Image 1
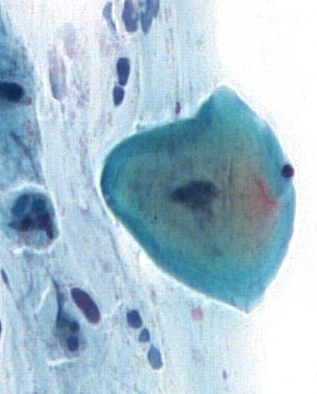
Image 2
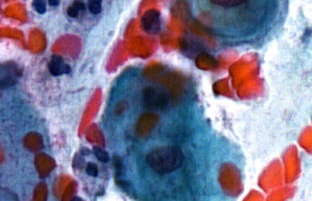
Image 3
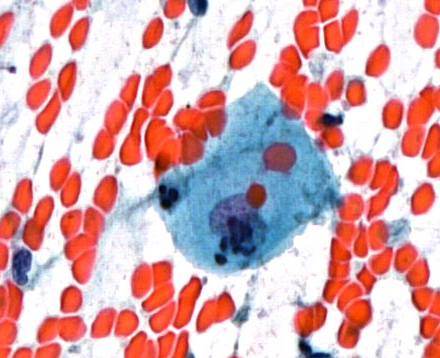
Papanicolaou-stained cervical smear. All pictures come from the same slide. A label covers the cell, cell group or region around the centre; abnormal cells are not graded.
Image 1: normal cells (NILM)
Image 2: normal cells (NILM)
Image 3: normal cells (NILM)